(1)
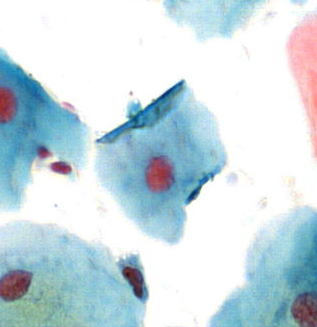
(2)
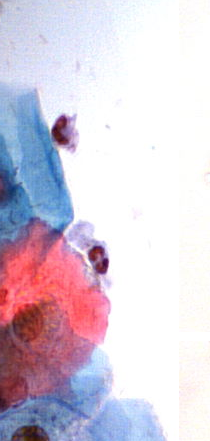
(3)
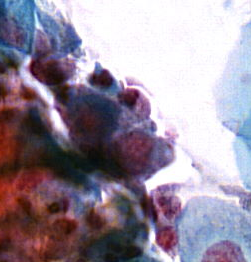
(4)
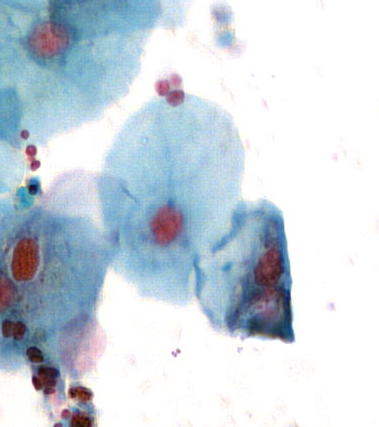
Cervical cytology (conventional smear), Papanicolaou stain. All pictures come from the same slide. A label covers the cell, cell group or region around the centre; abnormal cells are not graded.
Image 1: normal, NILM
Image 2: normal, NILM
Image 3: abnormal epithelial cells
Image 4: normal, NILM